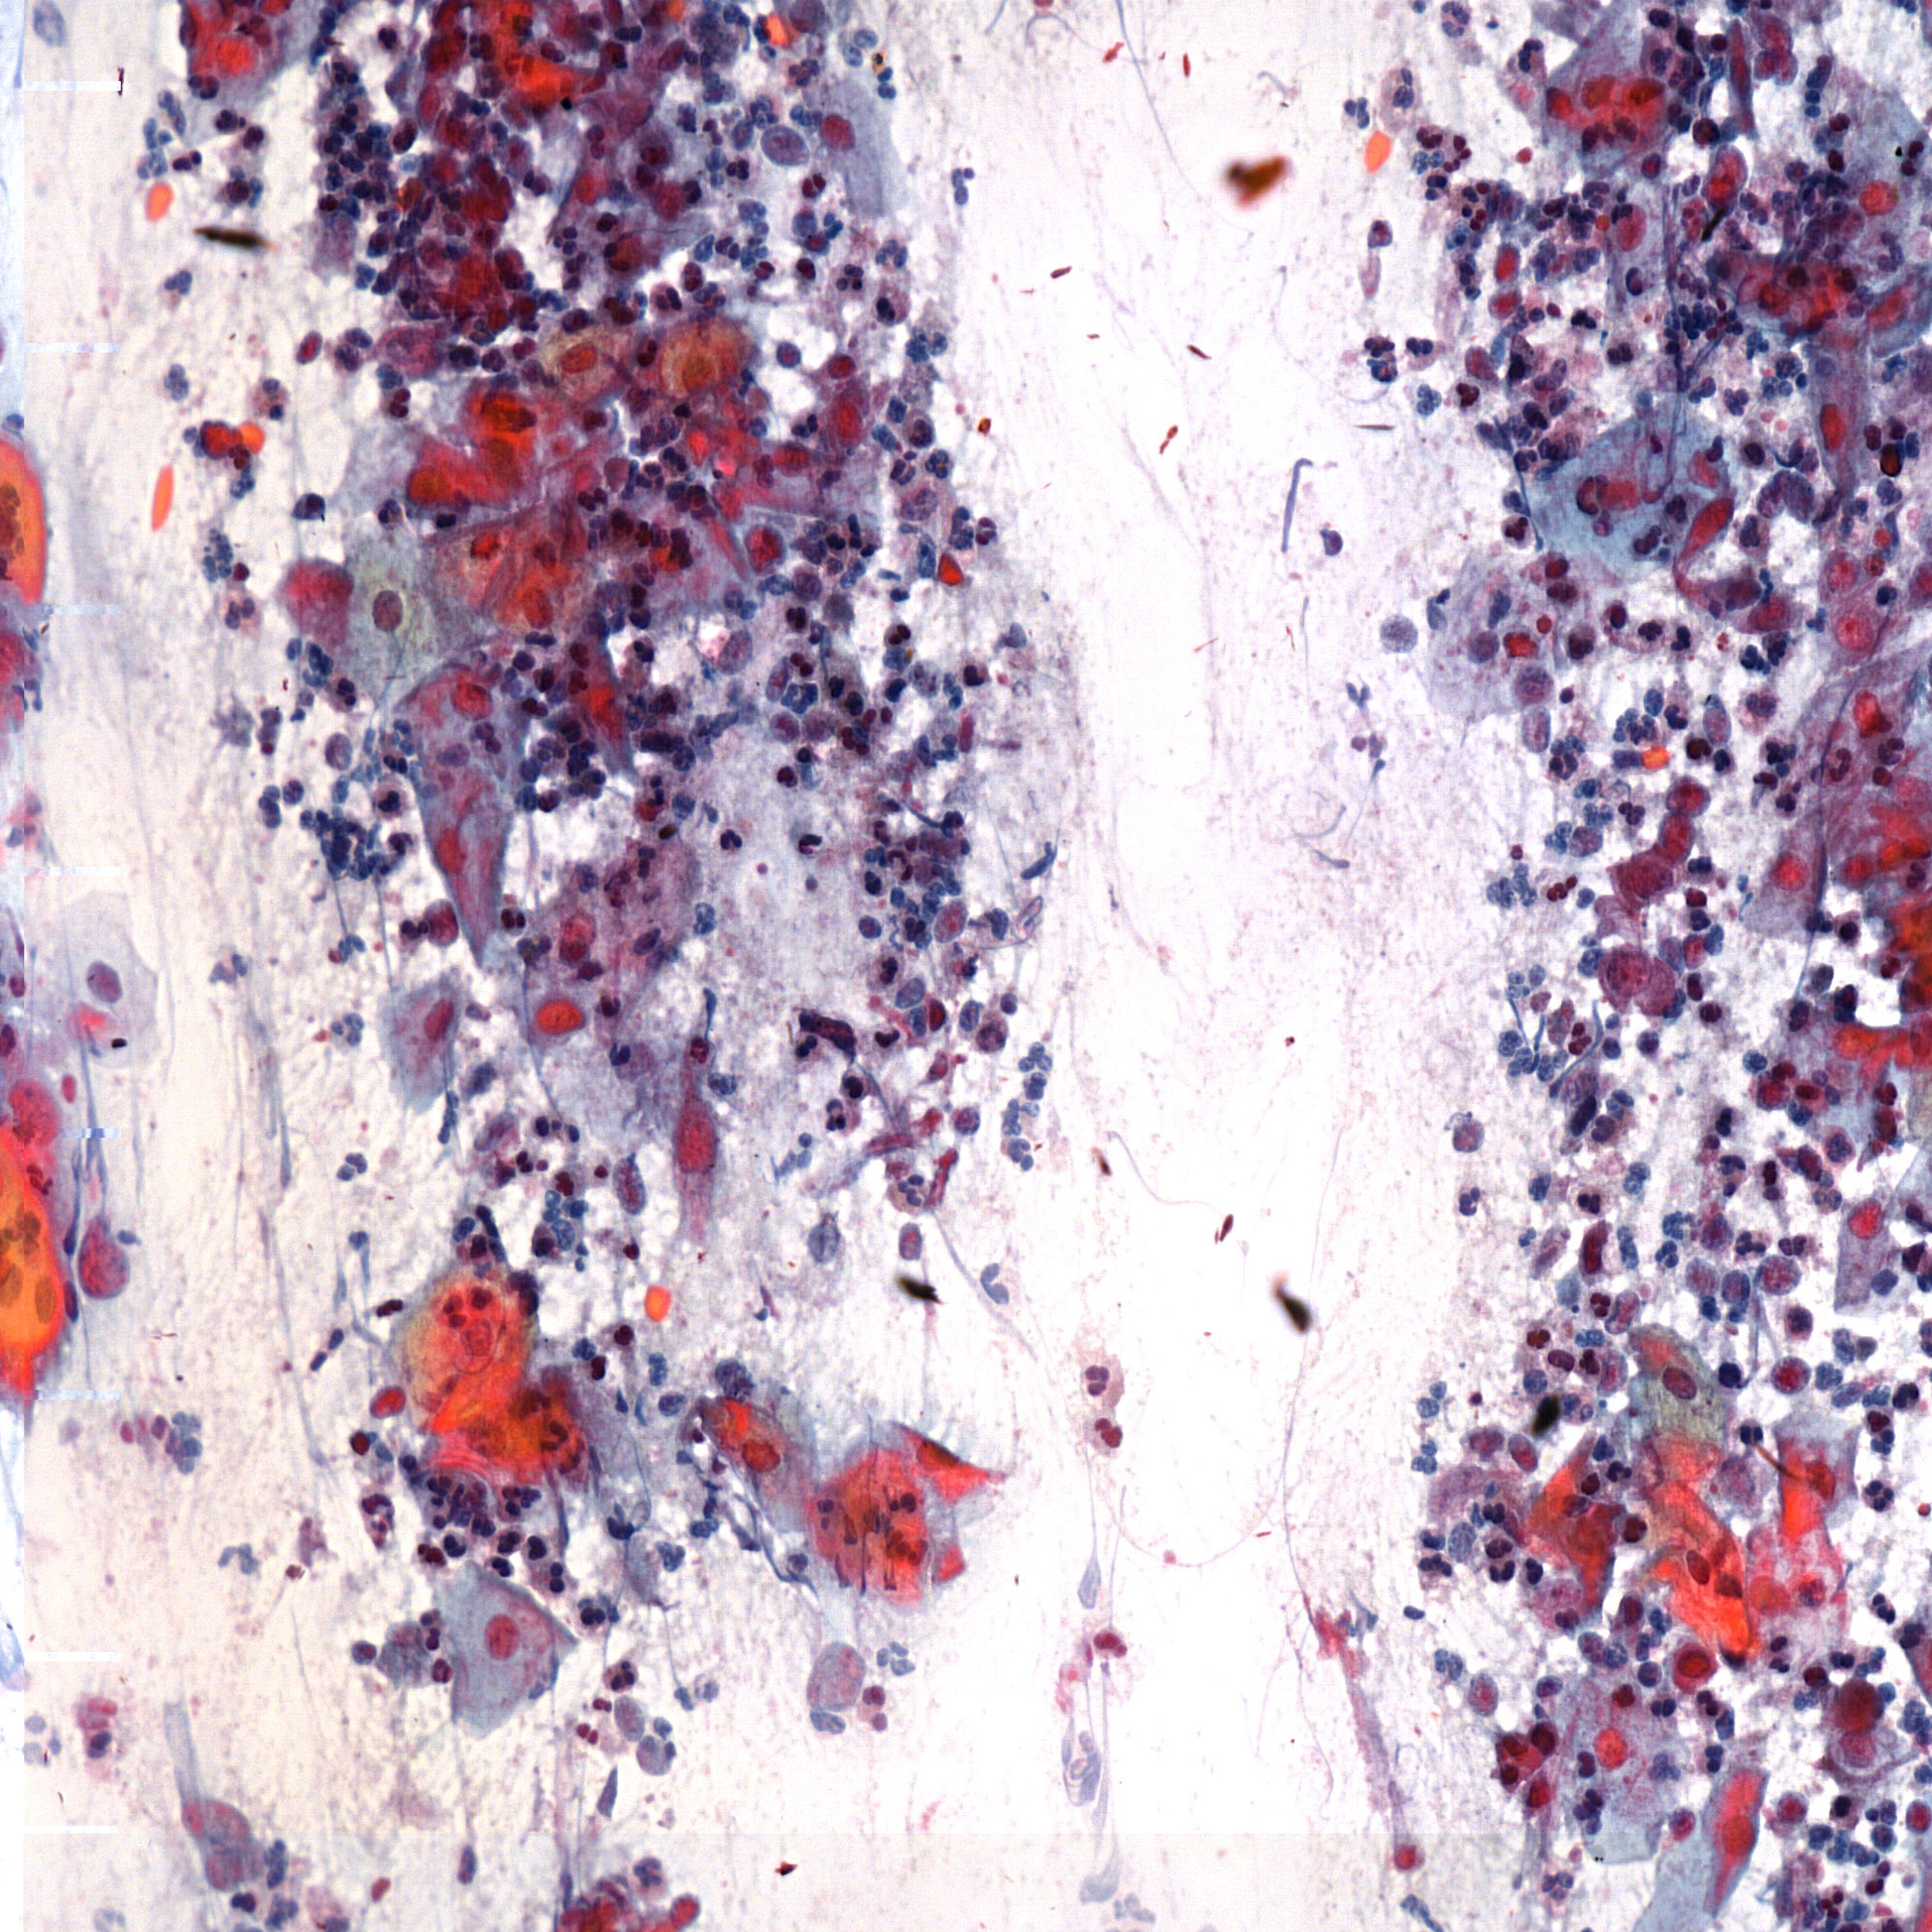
Digitized Pap smear, conventional preparation.
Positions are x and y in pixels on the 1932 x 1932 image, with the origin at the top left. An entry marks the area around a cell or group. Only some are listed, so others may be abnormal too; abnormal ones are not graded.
Abnormal cells (epithelial cell abnormality) at x=517, y=56
Not interpretable at x=1590, y=87
Not interpretable at x=1614, y=476
Not interpretable at x=26, y=537
Not interpretable at x=1910, y=956
Not interpretable at x=1866, y=1022
Not interpretable at x=1916, y=1078
Normal cells (NILM) at x=498, y=1392
Normal cells (NILM) at x=474, y=1644